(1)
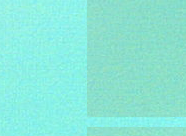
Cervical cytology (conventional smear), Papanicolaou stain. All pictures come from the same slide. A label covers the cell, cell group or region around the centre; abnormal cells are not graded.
Read as unsuitable for assessment.
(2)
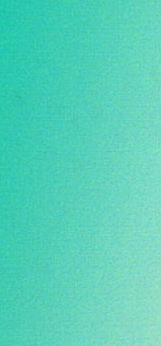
Read as unsuitable for assessment.
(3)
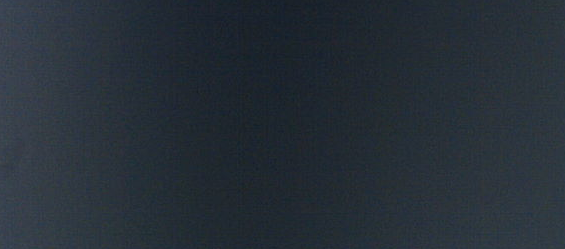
Unsuitable for assessment.
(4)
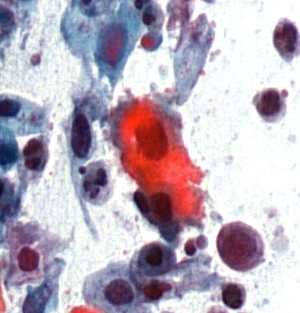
Classified as epithelial cell abnormality.
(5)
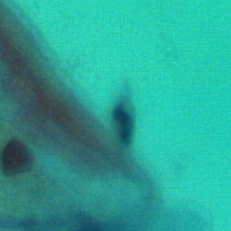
Read as unsuitable for assessment.